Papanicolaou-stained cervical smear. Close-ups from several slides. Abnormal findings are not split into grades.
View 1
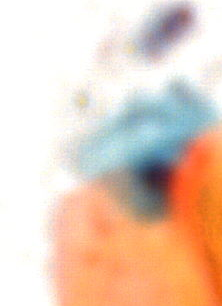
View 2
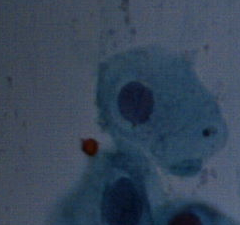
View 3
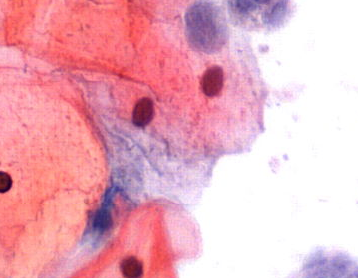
{"view_1": "not interpretable", "view_2": "abnormal cells (epithelial cell abnormality)", "view_3": "normal cells (NILM)"}